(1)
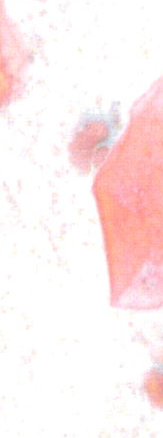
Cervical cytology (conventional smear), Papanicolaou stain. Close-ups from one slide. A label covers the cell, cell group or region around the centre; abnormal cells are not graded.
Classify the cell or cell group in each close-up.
Not suitable for evaluation.
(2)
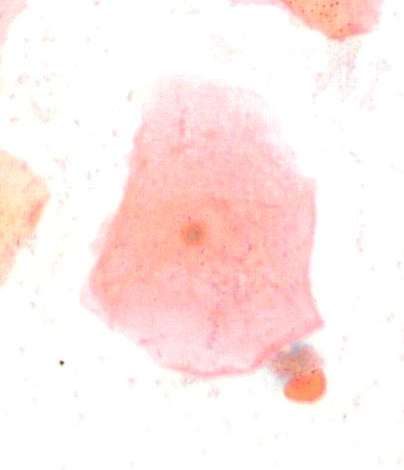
Interpretation: no epithelial abnormality (NILM).
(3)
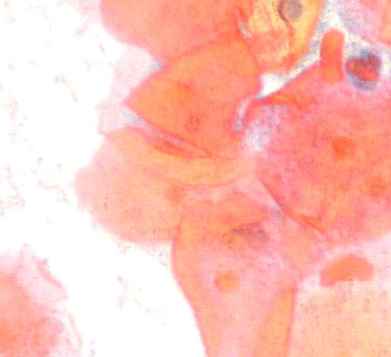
Classified as no epithelial abnormality (NILM).